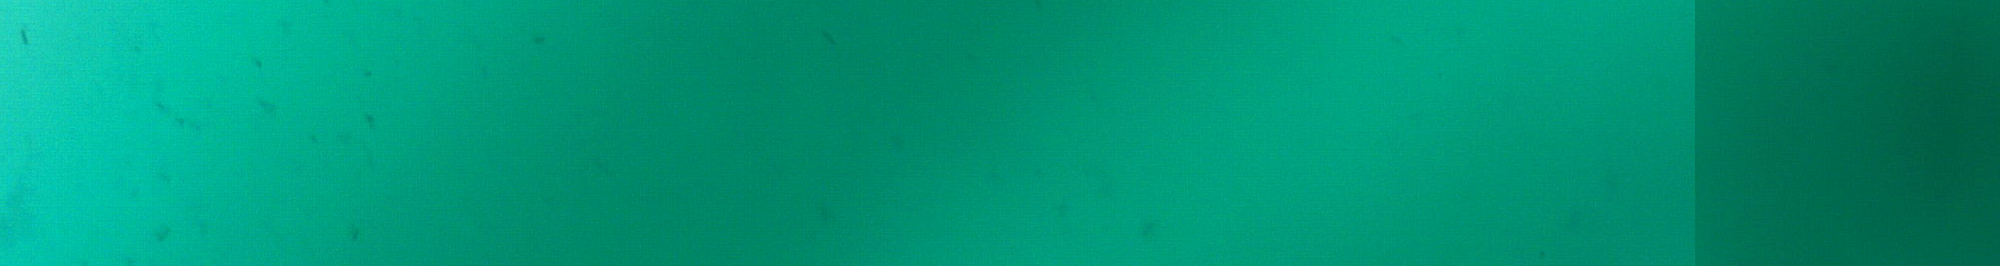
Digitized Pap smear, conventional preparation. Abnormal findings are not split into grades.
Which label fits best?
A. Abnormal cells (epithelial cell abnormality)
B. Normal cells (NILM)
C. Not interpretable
C. Not interpretable